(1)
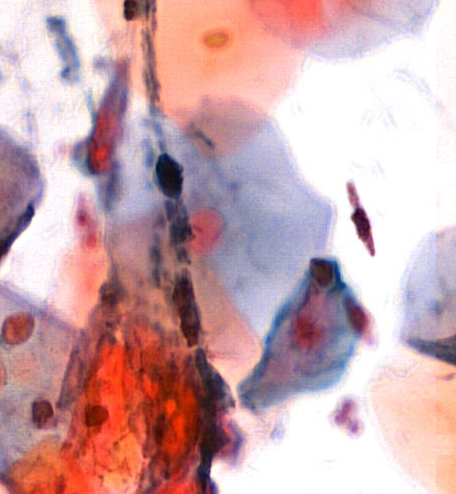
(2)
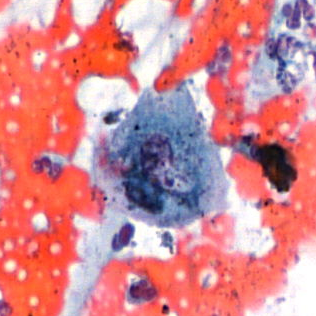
Cervical cytology (conventional smear), Papanicolaou stain.
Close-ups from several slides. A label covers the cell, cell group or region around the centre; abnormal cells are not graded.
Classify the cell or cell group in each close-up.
Image 1: no epithelial abnormality (NILM)
Image 2: not suitable for evaluation